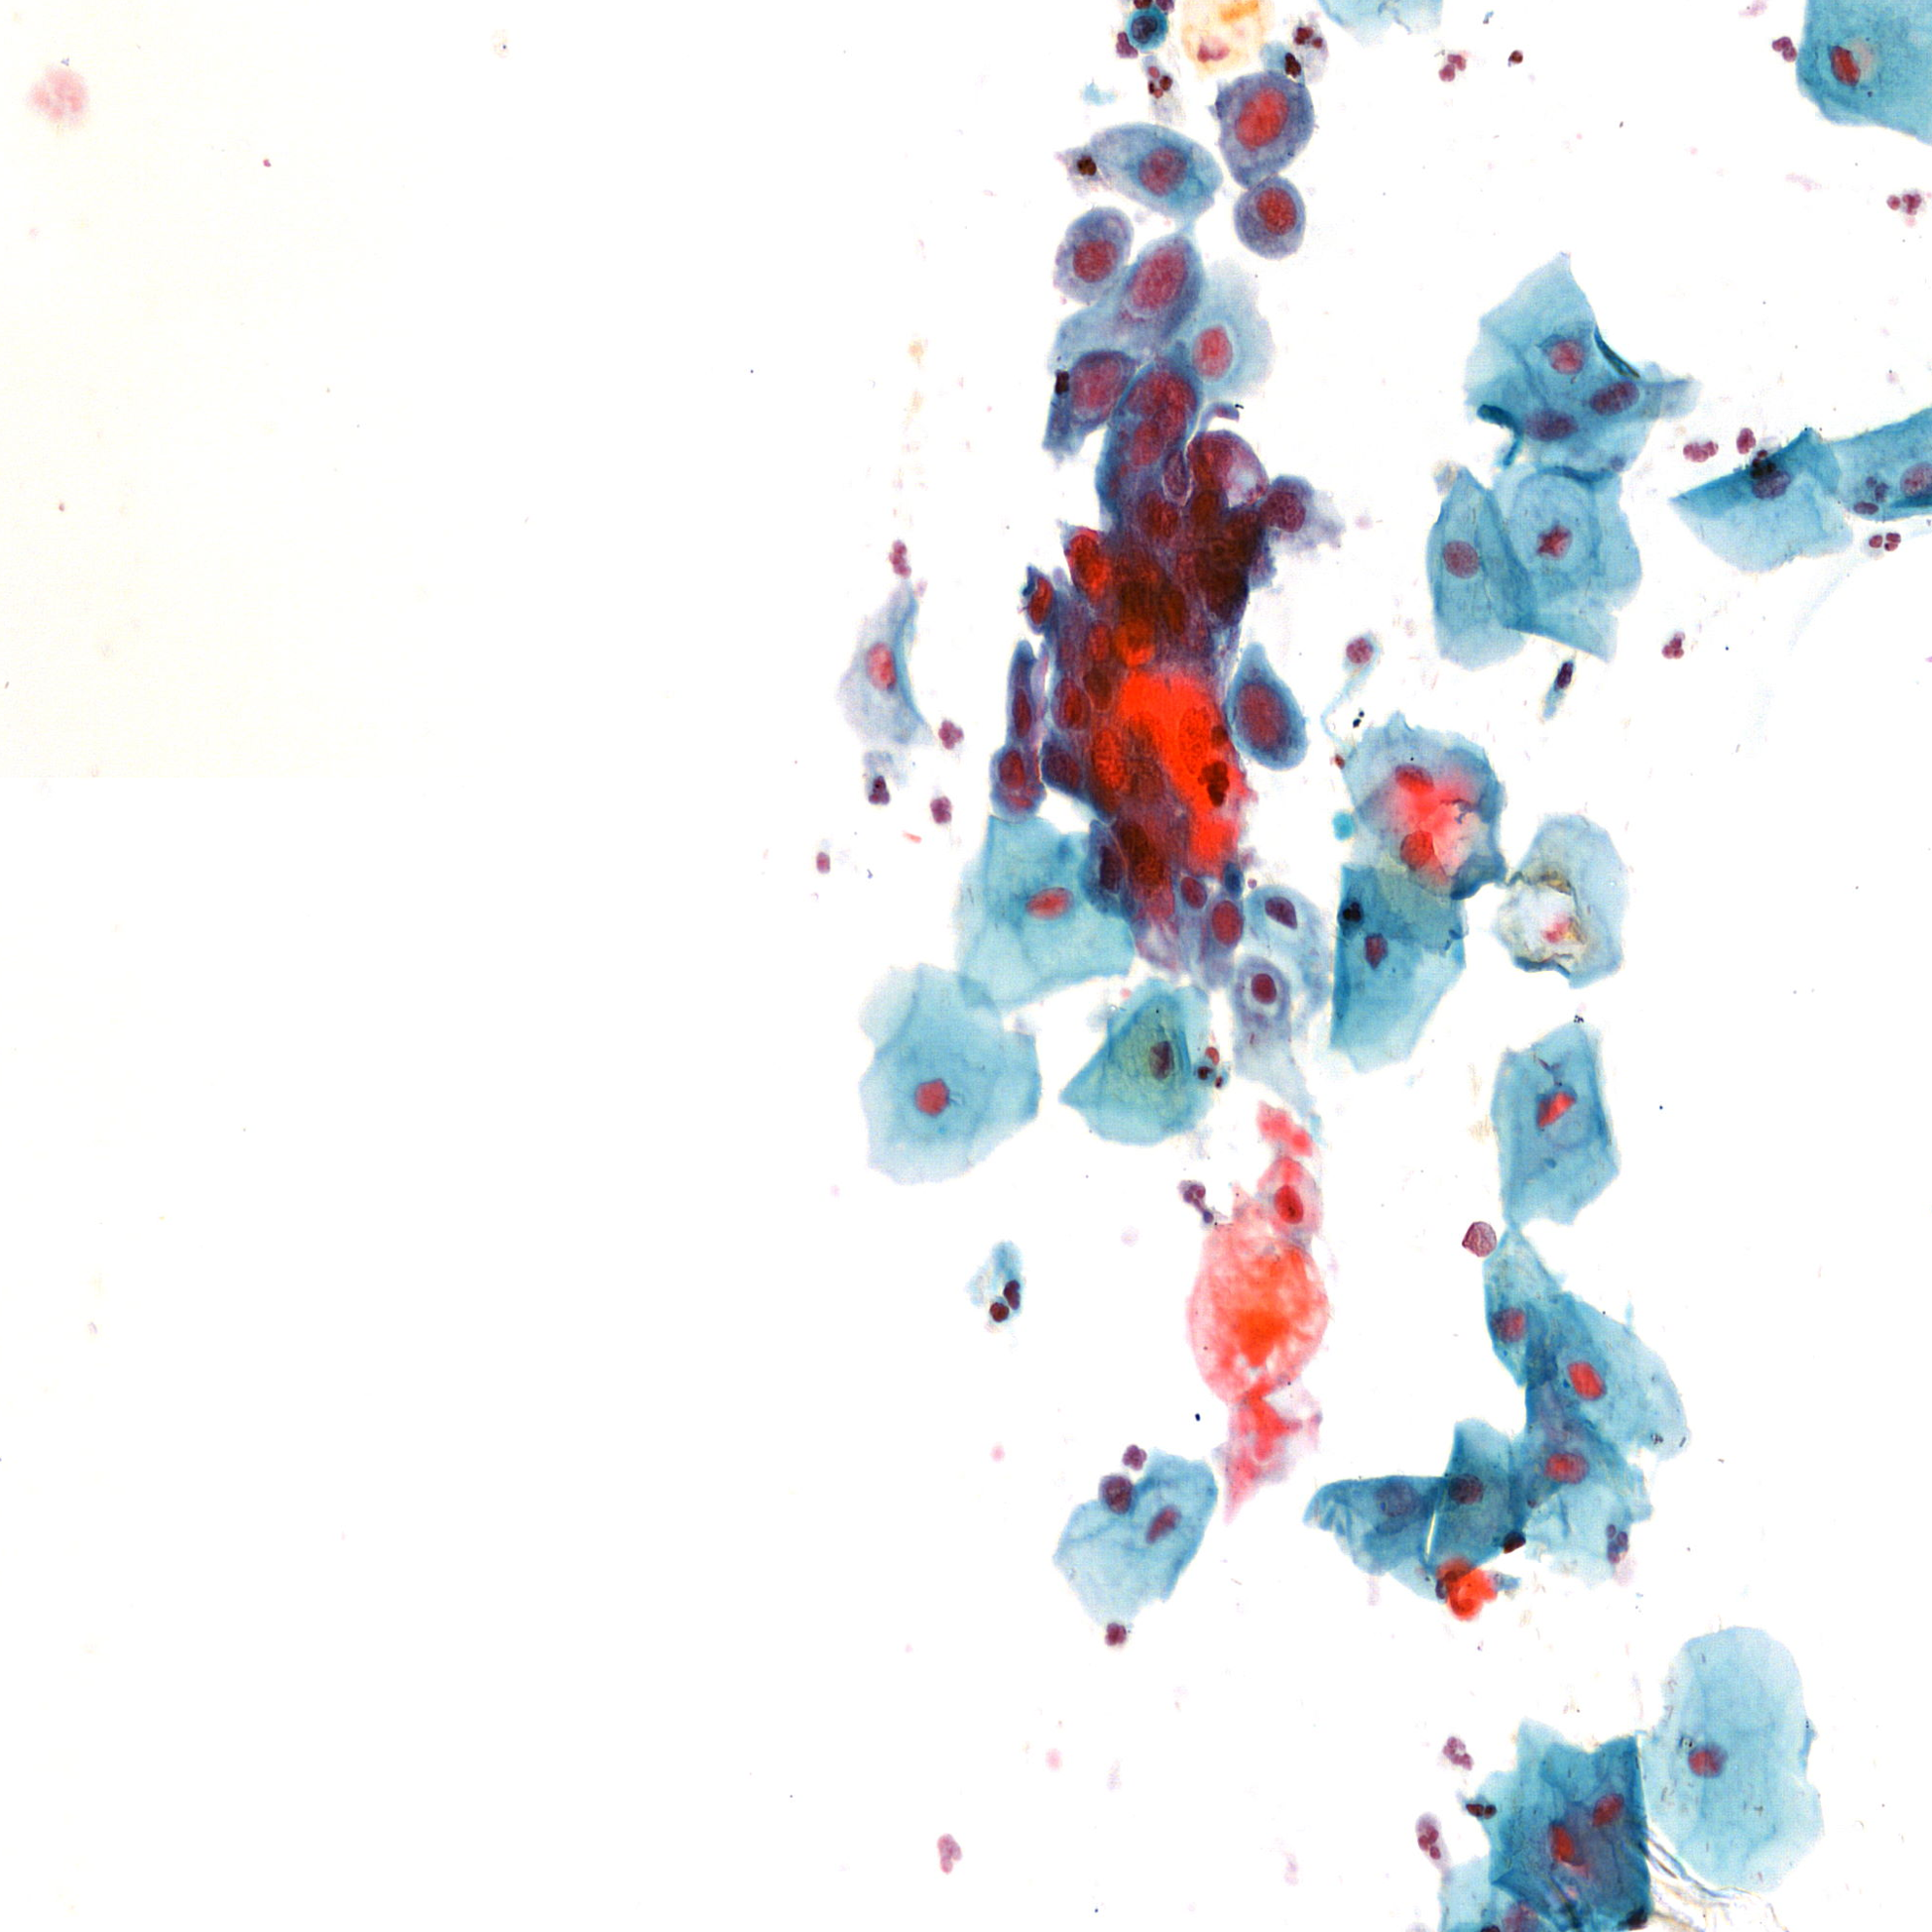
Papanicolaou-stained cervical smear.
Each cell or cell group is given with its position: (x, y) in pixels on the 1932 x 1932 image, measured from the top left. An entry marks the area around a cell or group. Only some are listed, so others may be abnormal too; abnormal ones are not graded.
1. Normal cells (NILM): (1870, 73)
2. Normal cells (NILM): (1759, 492)
3. Abnormal epithelial cells: (1152, 726)
4. Normal cells (NILM): (1135, 1534)
5. Normal cells (NILM): (1725, 1732)
6. Normal cells (NILM): (1542, 1816)